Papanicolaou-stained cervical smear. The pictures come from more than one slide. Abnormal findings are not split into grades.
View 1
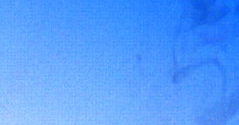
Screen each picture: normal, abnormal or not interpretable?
Seen here: not suitable for evaluation.
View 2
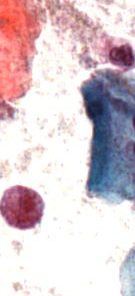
Seen here: not suitable for evaluation.